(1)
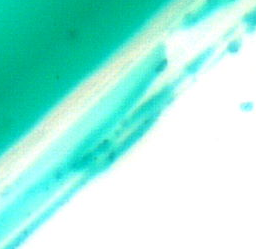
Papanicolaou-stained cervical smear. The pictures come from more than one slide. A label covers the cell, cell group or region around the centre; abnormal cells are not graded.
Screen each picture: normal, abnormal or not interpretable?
Read as unsuitable for assessment.
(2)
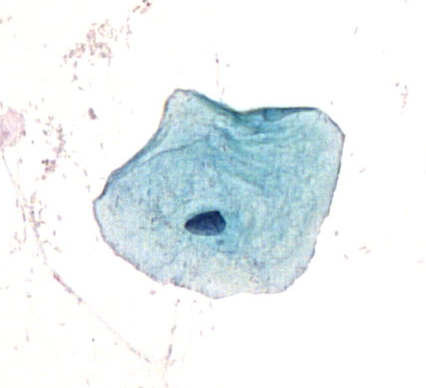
Seen here: negative for intraepithelial lesion or malignancy (NILM).
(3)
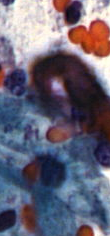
Seen here: unsuitable for assessment.